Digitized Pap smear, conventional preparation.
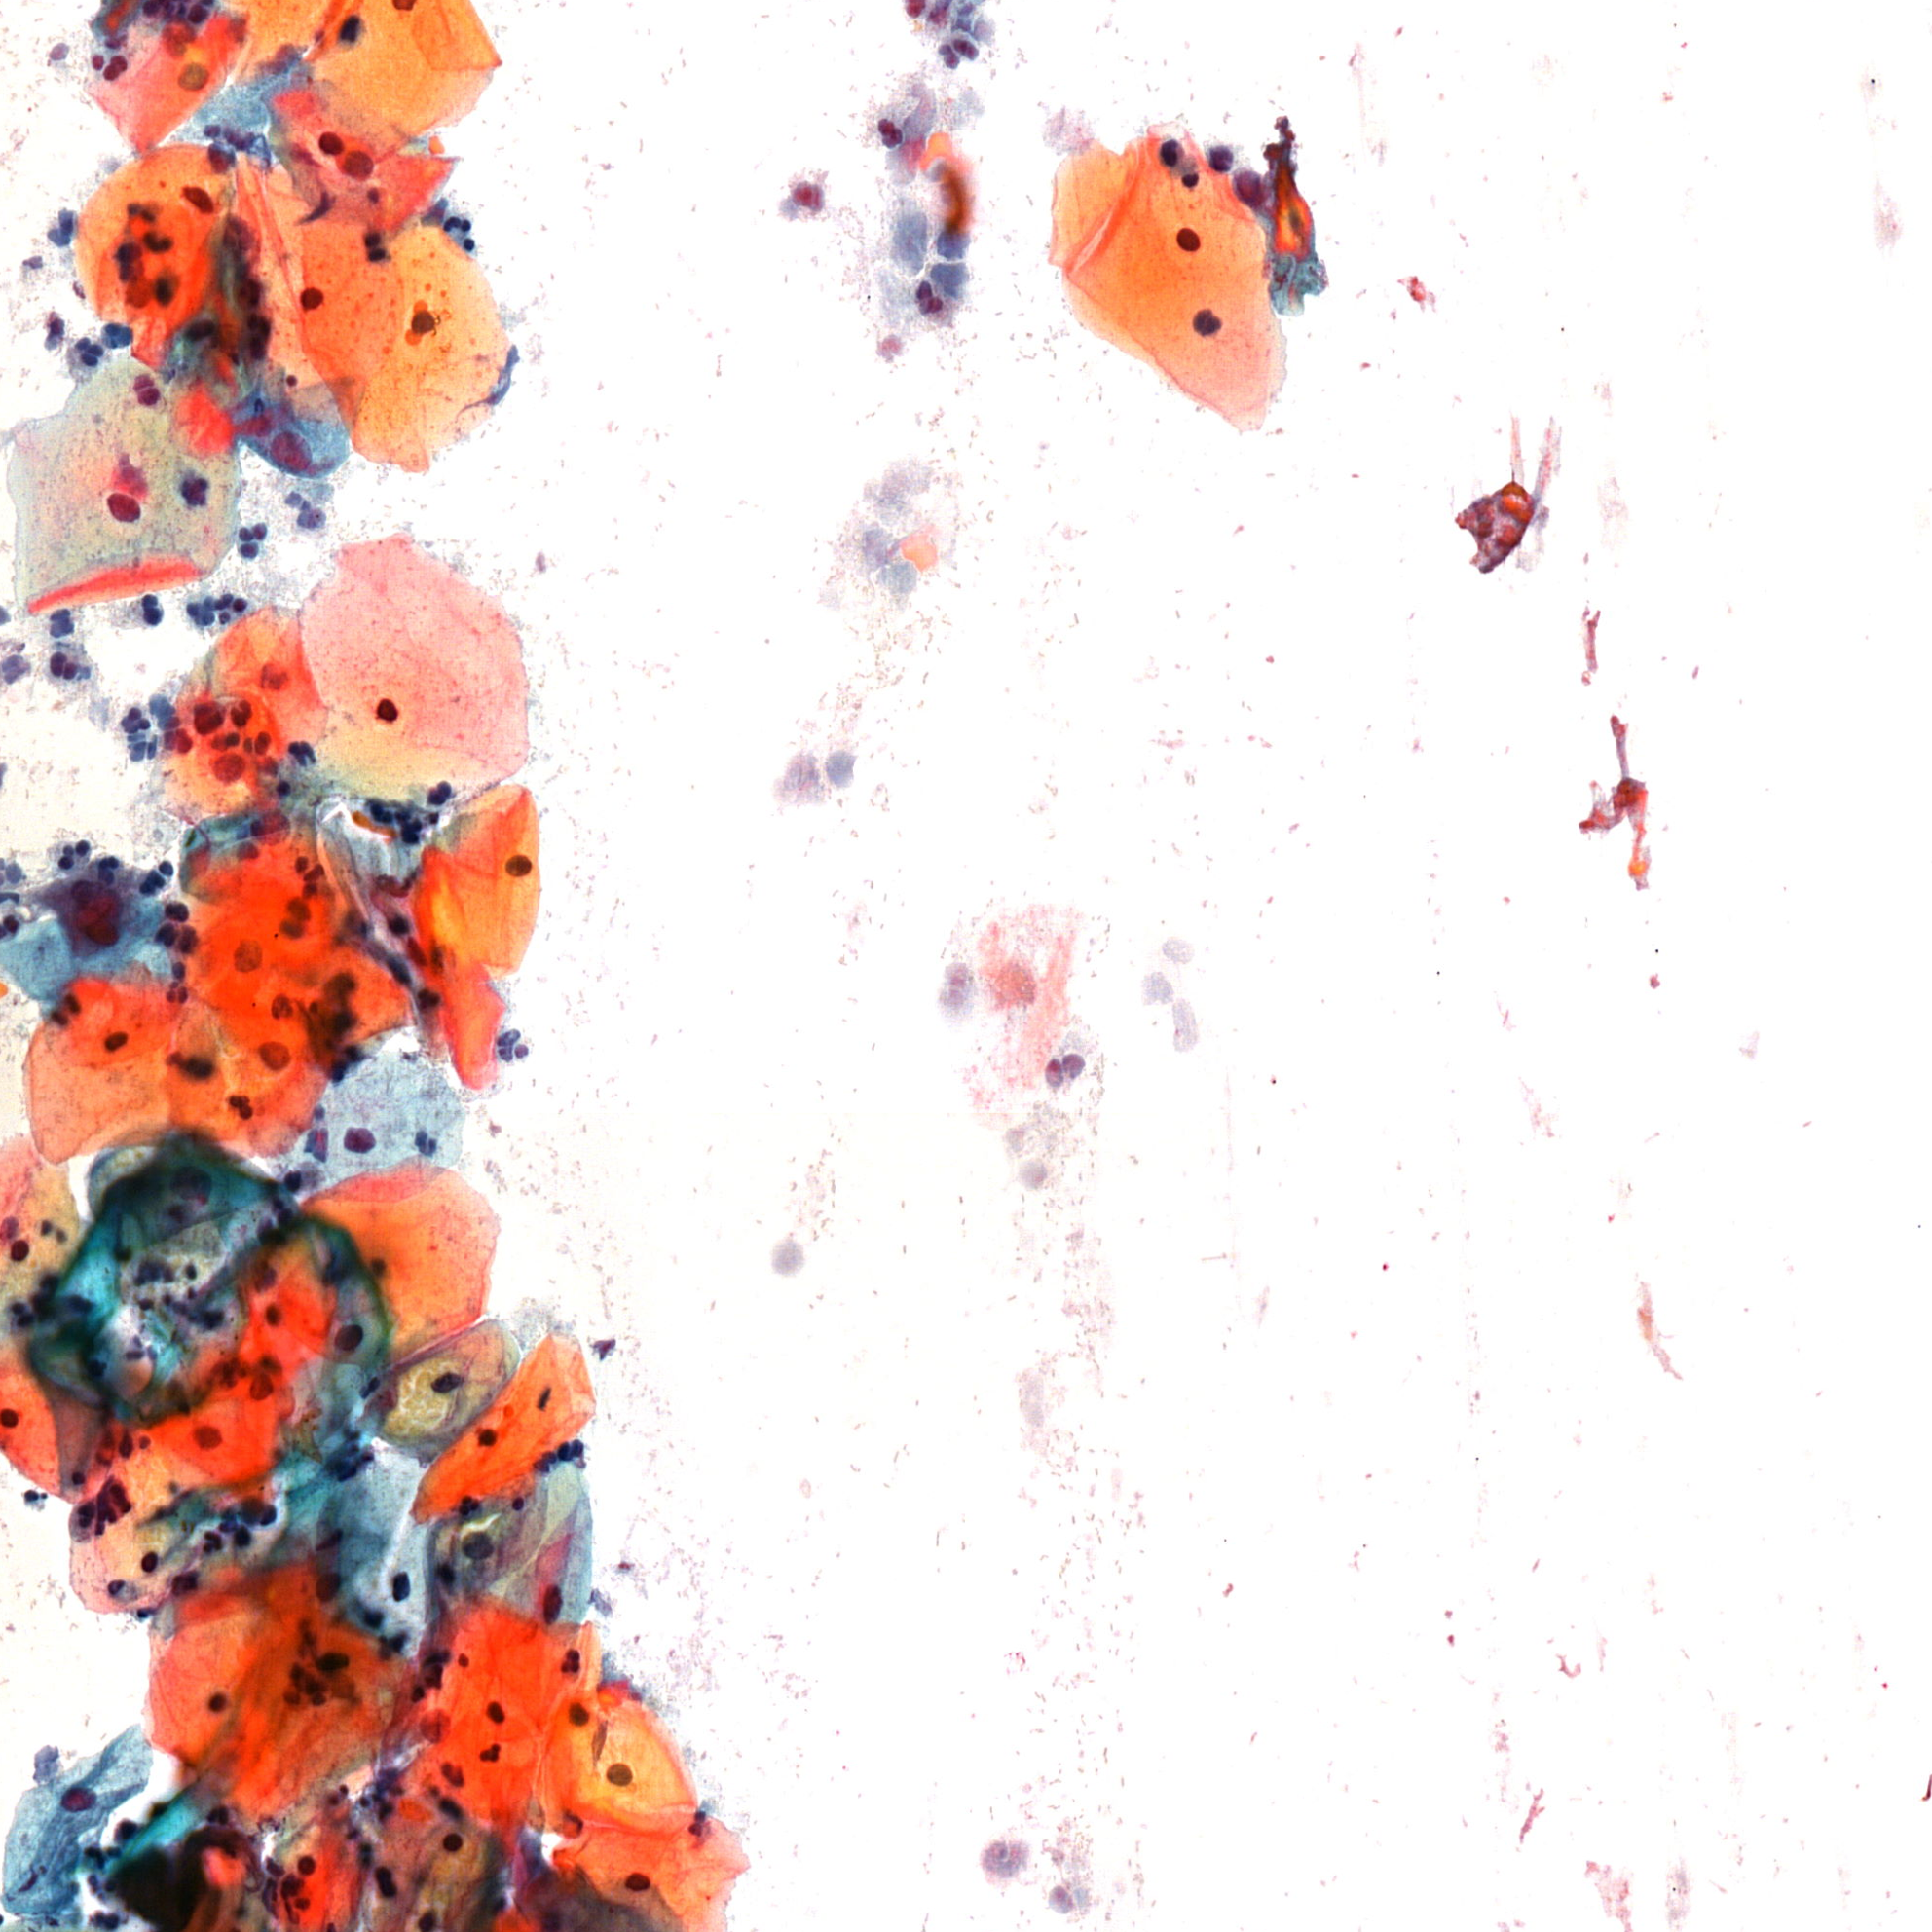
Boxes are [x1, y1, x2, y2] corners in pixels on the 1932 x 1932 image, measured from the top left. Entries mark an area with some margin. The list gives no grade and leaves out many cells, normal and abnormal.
1. Not suitable for evaluation: [68, 1213, 279, 1424]